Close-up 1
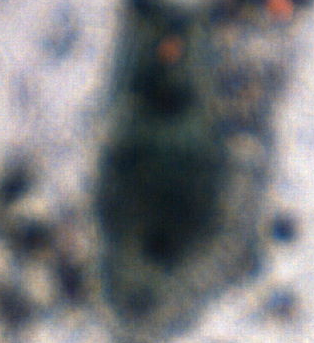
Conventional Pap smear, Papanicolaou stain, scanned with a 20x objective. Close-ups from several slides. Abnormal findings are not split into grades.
Interpretation: not interpretable.
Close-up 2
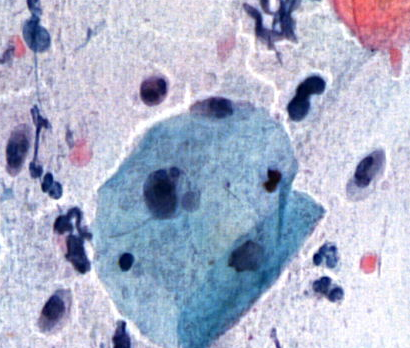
Classified as not interpretable.
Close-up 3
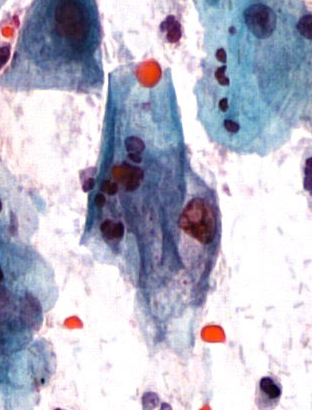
Normal, NILM.
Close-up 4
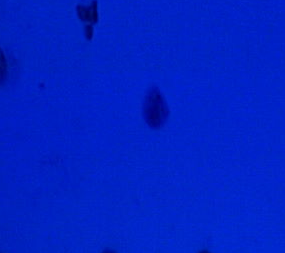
Not interpretable.
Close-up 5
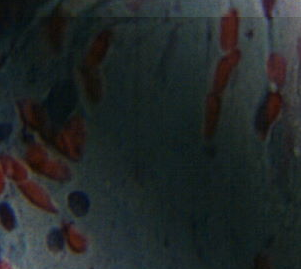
Classified as not interpretable.
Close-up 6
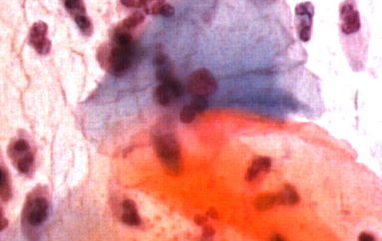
Classified as not interpretable.
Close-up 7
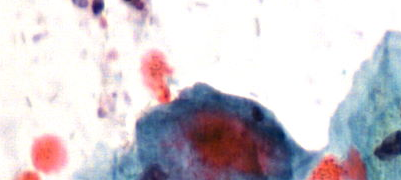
Interpretation: not interpretable.
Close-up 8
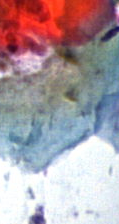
Classified as not interpretable.